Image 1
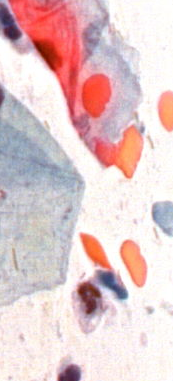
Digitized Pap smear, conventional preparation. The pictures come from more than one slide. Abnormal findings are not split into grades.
Interpretation: unsuitable for assessment.
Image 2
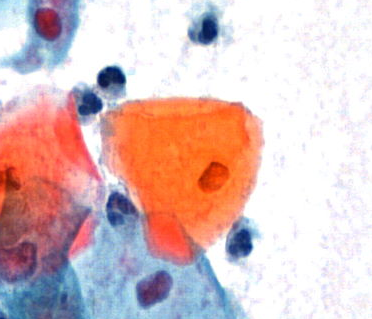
Seen here: normal, NILM.
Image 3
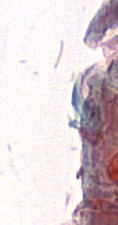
Unsuitable for assessment.
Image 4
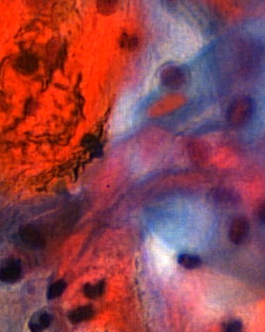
Read as unsuitable for assessment.
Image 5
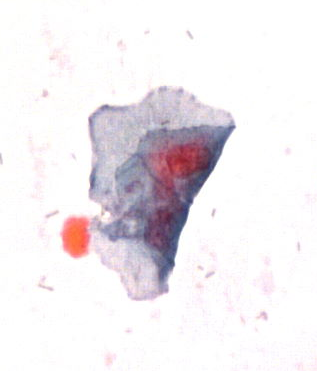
Interpretation: normal, NILM.